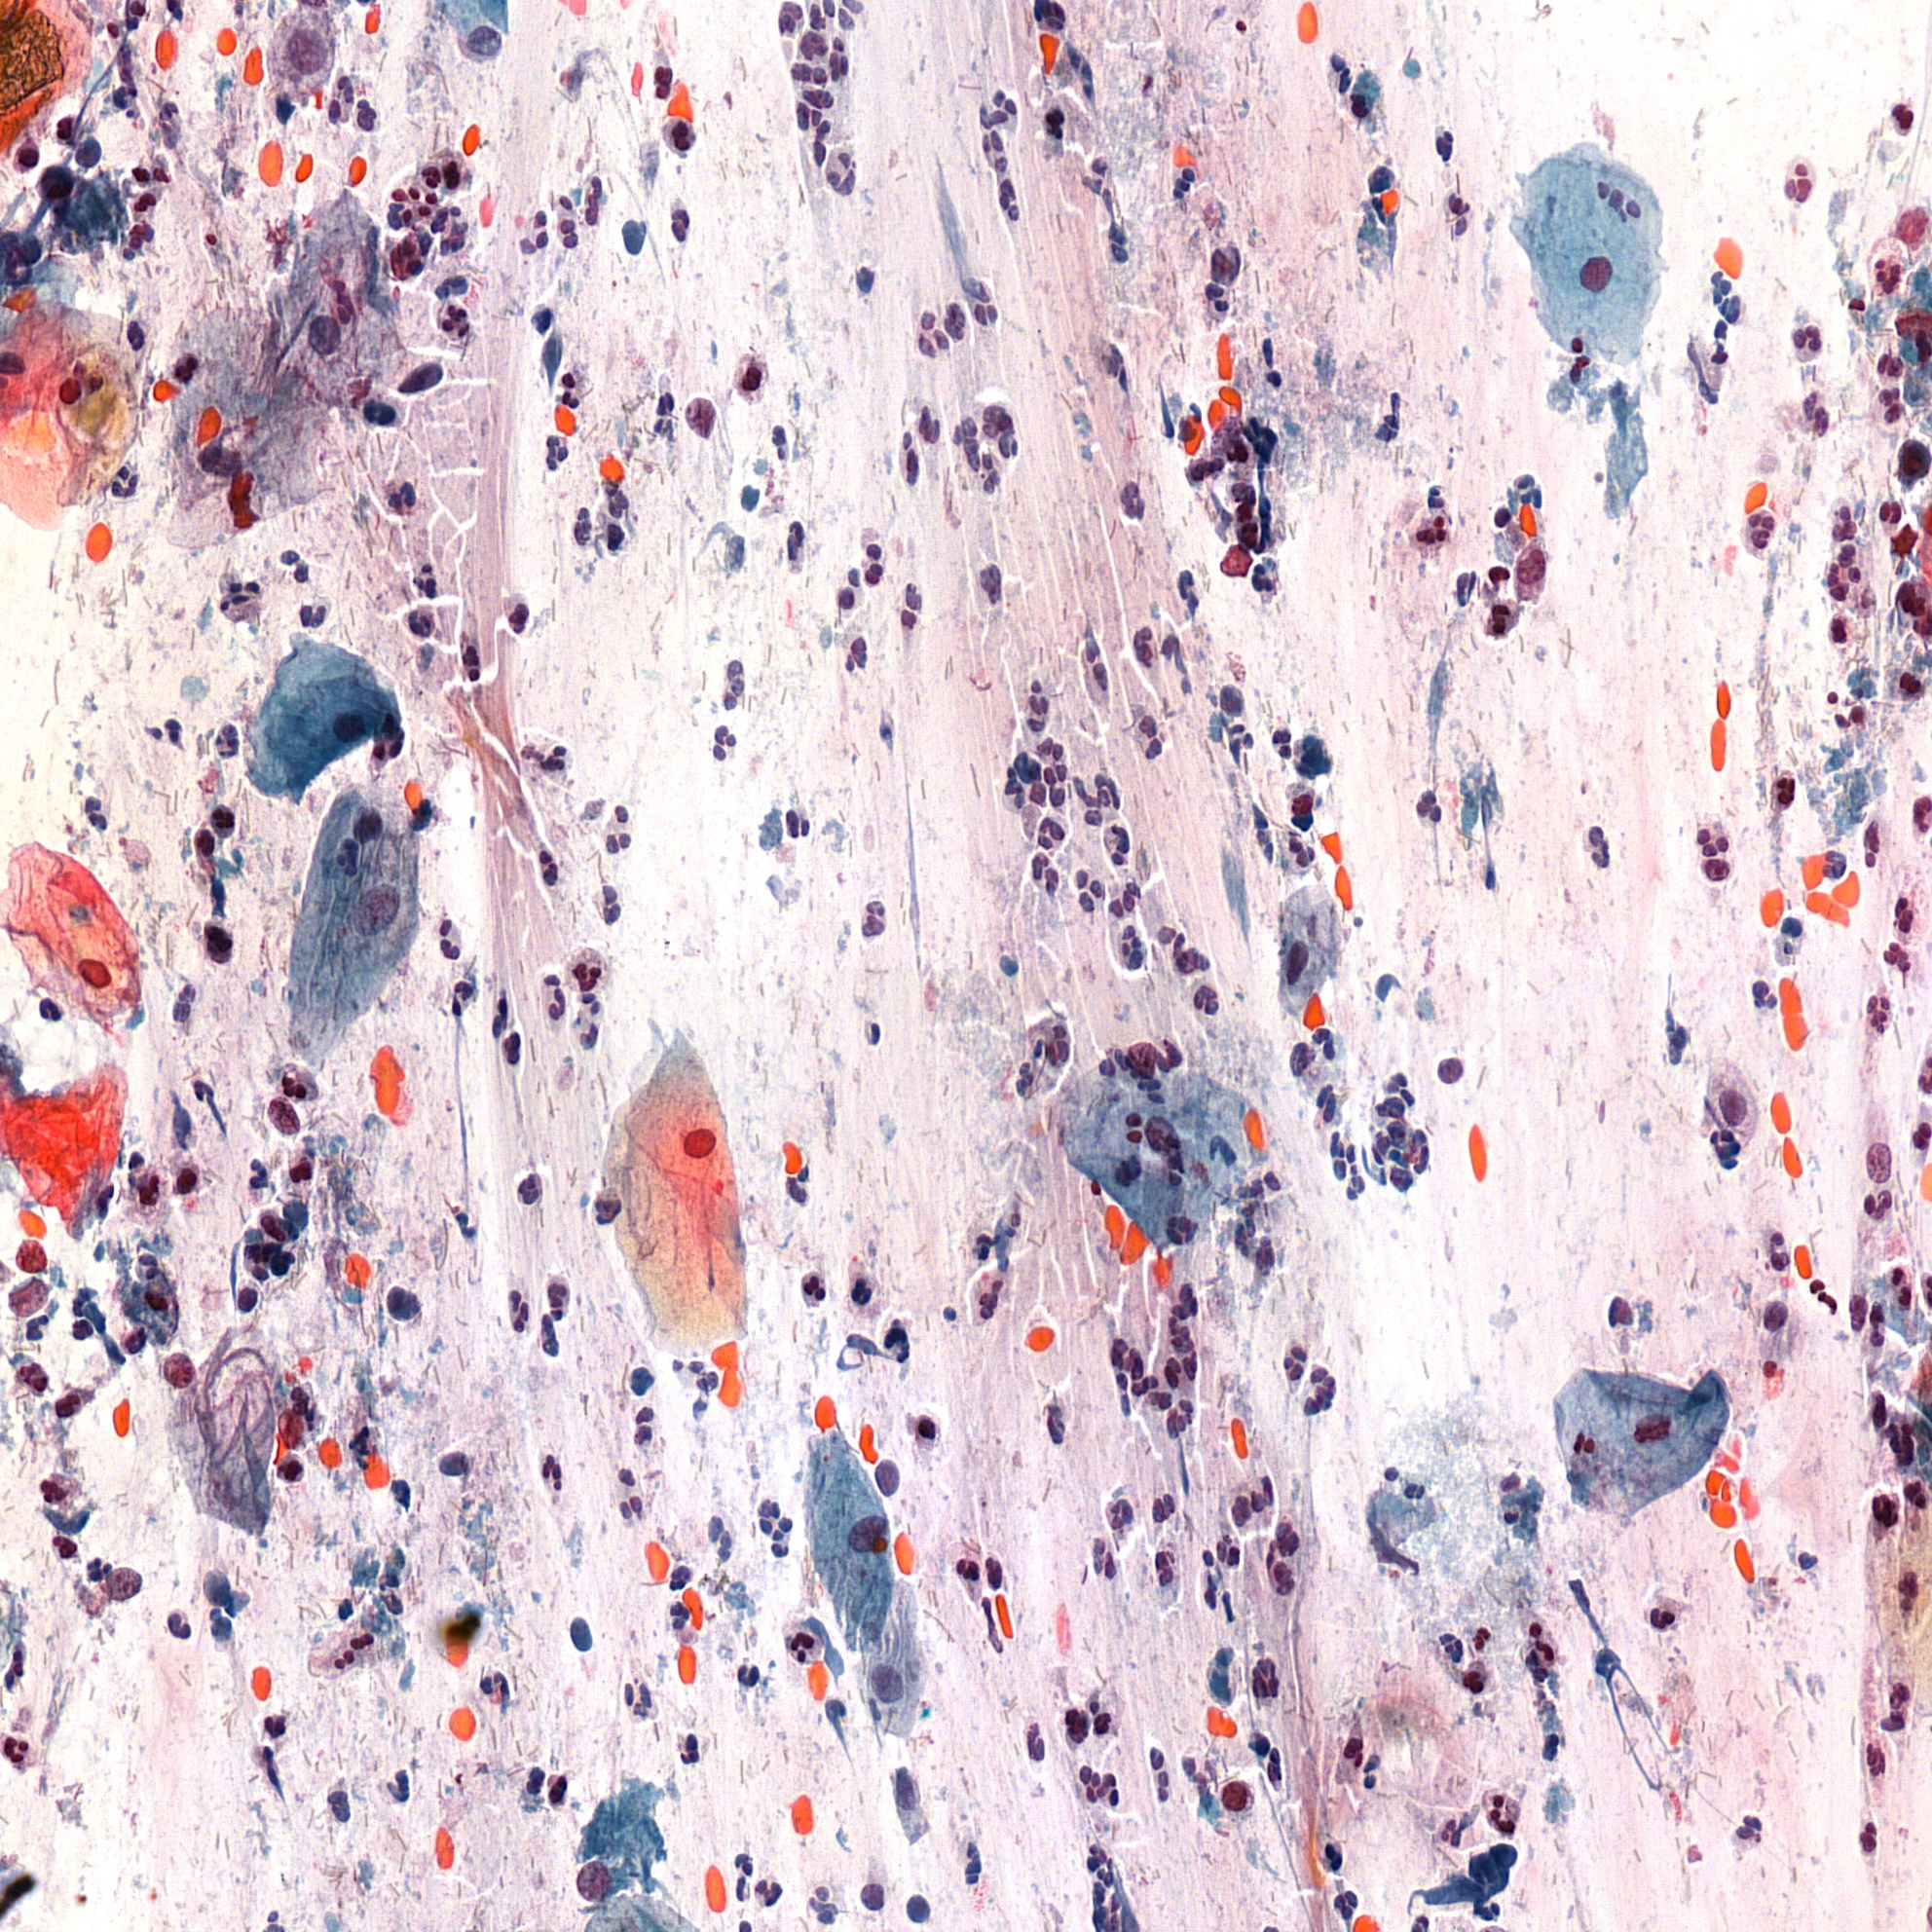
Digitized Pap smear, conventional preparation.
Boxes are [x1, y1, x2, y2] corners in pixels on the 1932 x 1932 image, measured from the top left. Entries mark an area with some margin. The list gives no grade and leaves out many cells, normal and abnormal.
1. Abnormal cells (epithelial cell abnormality): [134, 271, 412, 554]